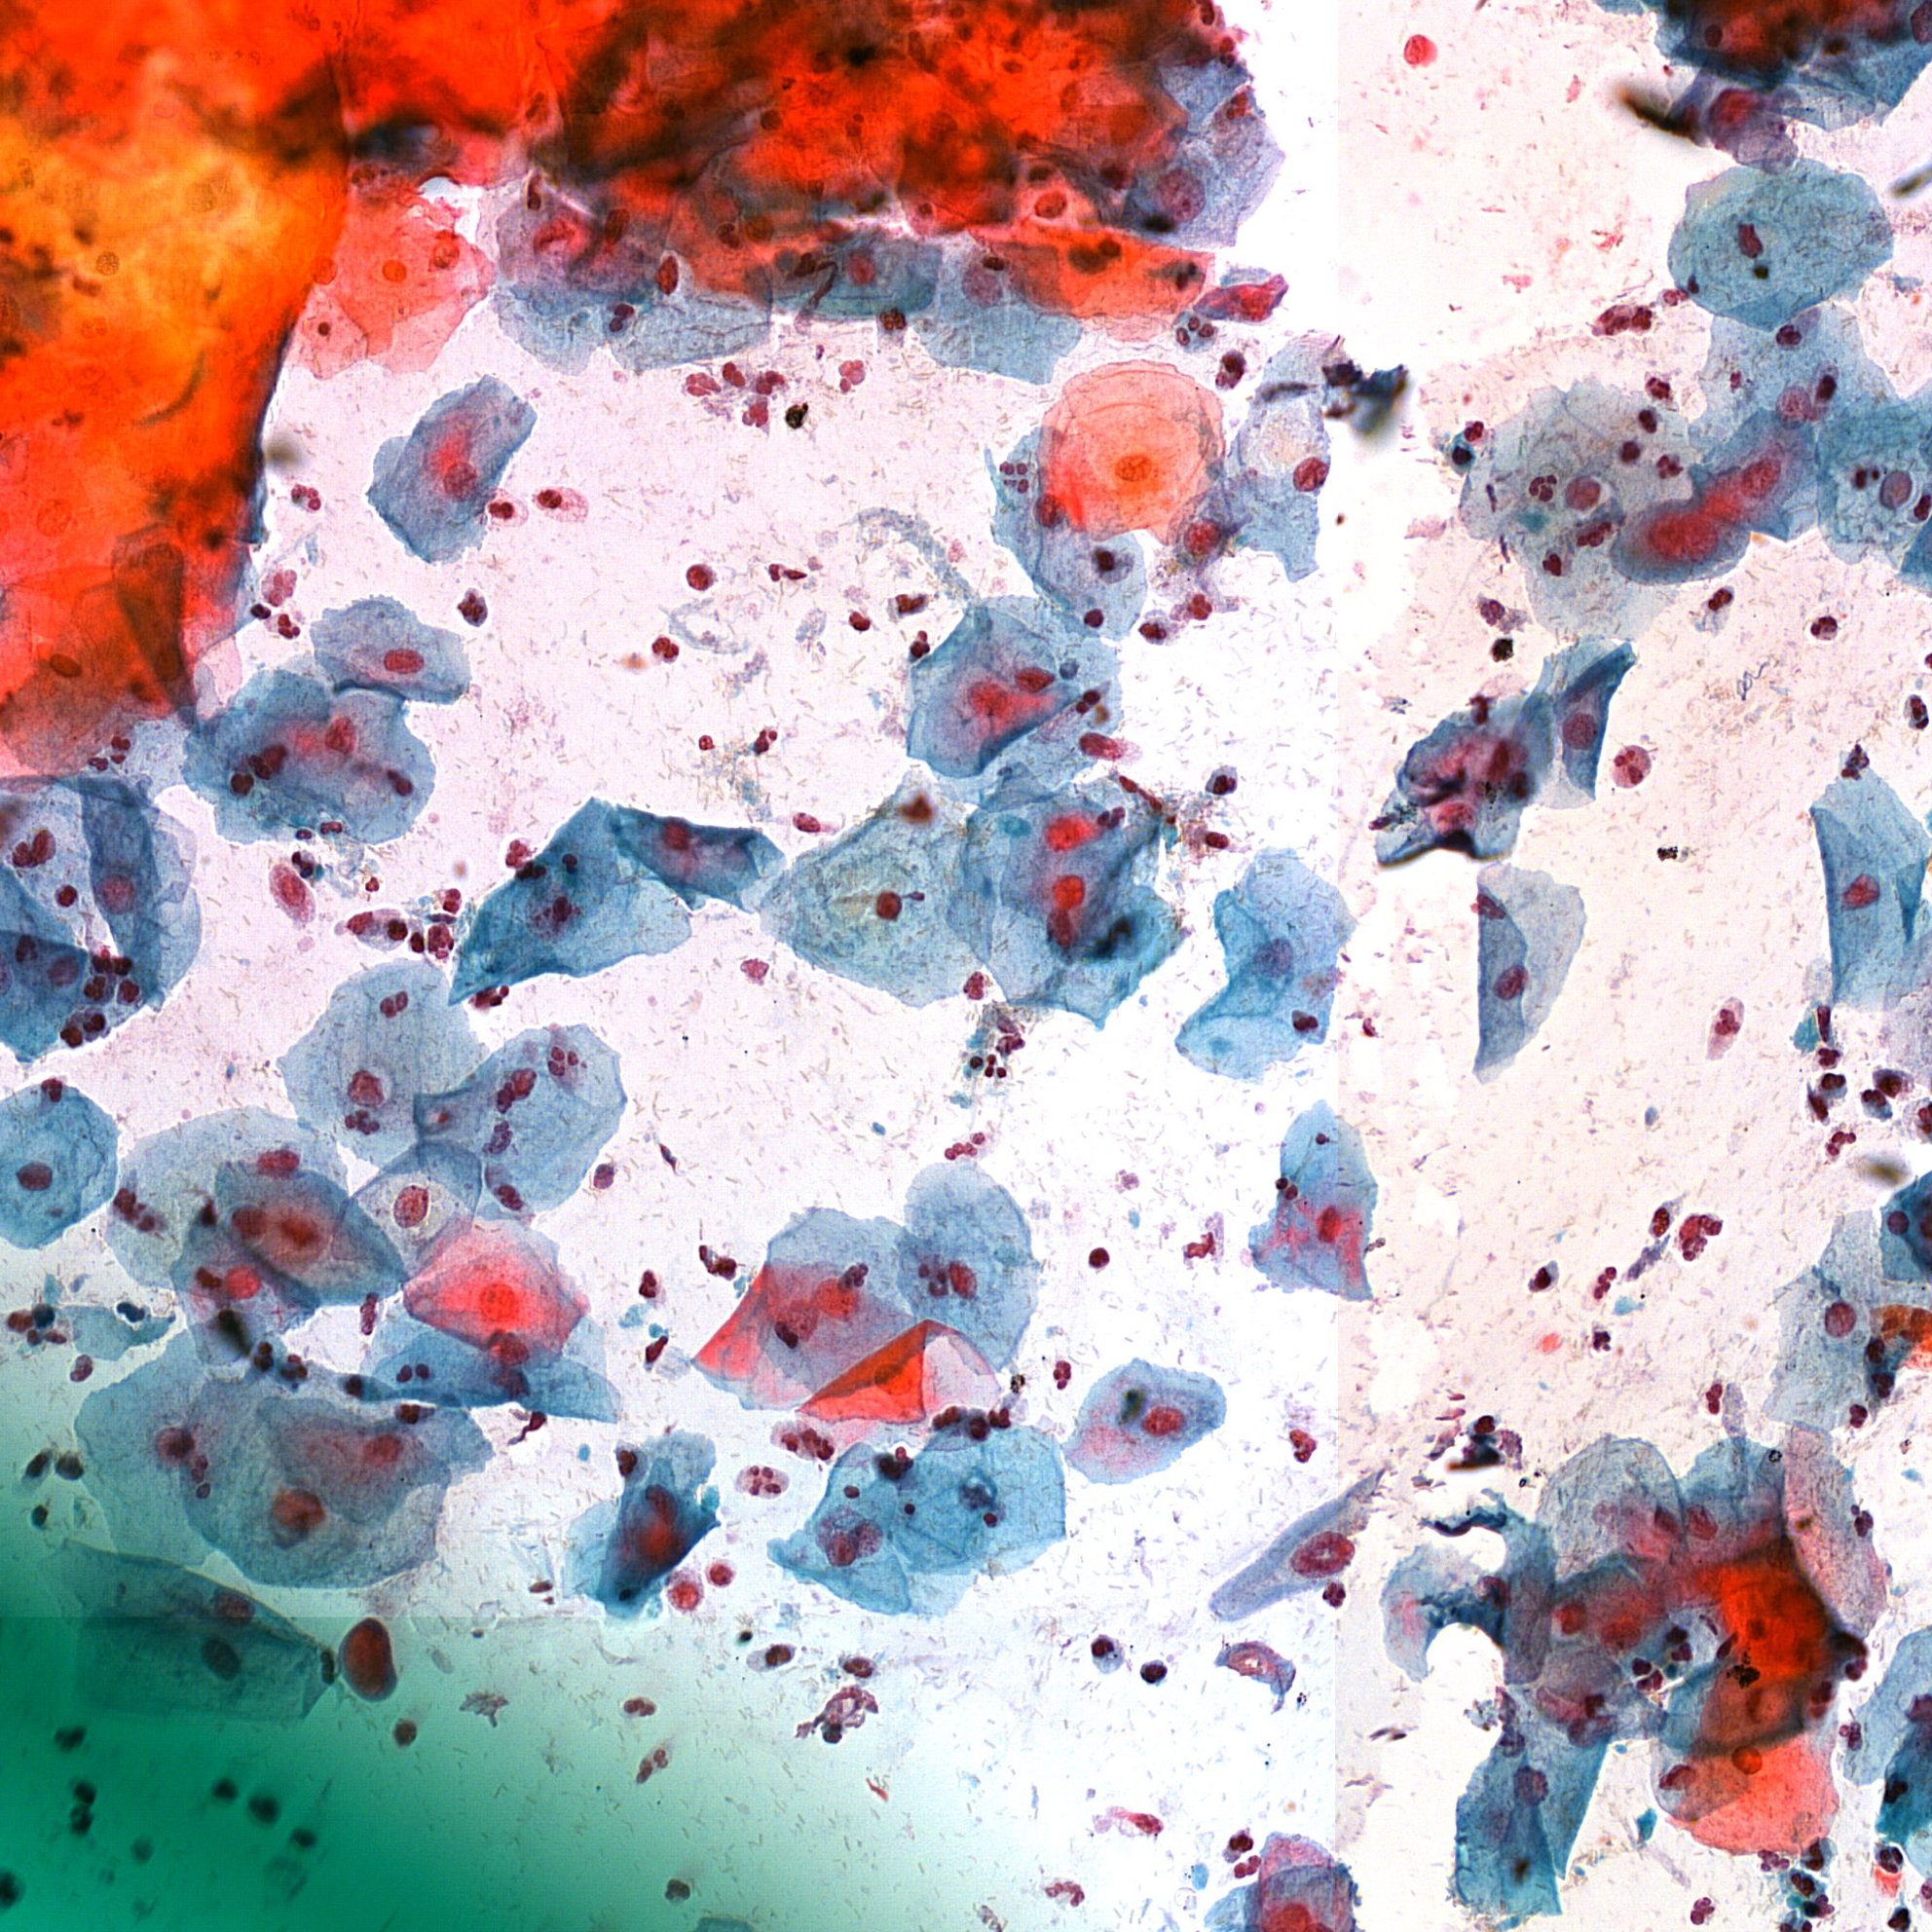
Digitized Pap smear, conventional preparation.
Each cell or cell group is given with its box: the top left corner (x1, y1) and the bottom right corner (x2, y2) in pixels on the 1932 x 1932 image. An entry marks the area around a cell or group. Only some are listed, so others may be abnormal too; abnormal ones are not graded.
- x1=1741, y1=767, x2=1932, y2=1095: no epithelial abnormality (NILM)
- x1=0, y1=997, x2=213, y2=1334: no epithelial abnormality (NILM)
- x1=1156, y1=1139, x2=1378, y2=1365: no epithelial abnormality (NILM)
- x1=1362, y1=1646, x2=1675, y2=1932: no epithelial abnormality (NILM)